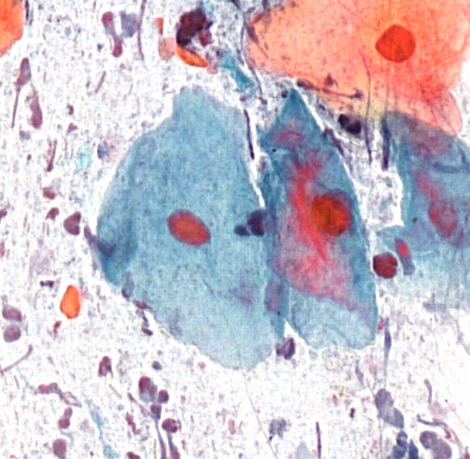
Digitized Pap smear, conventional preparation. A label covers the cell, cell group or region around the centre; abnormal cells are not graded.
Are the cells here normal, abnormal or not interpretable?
Classified as normal cells (NILM).